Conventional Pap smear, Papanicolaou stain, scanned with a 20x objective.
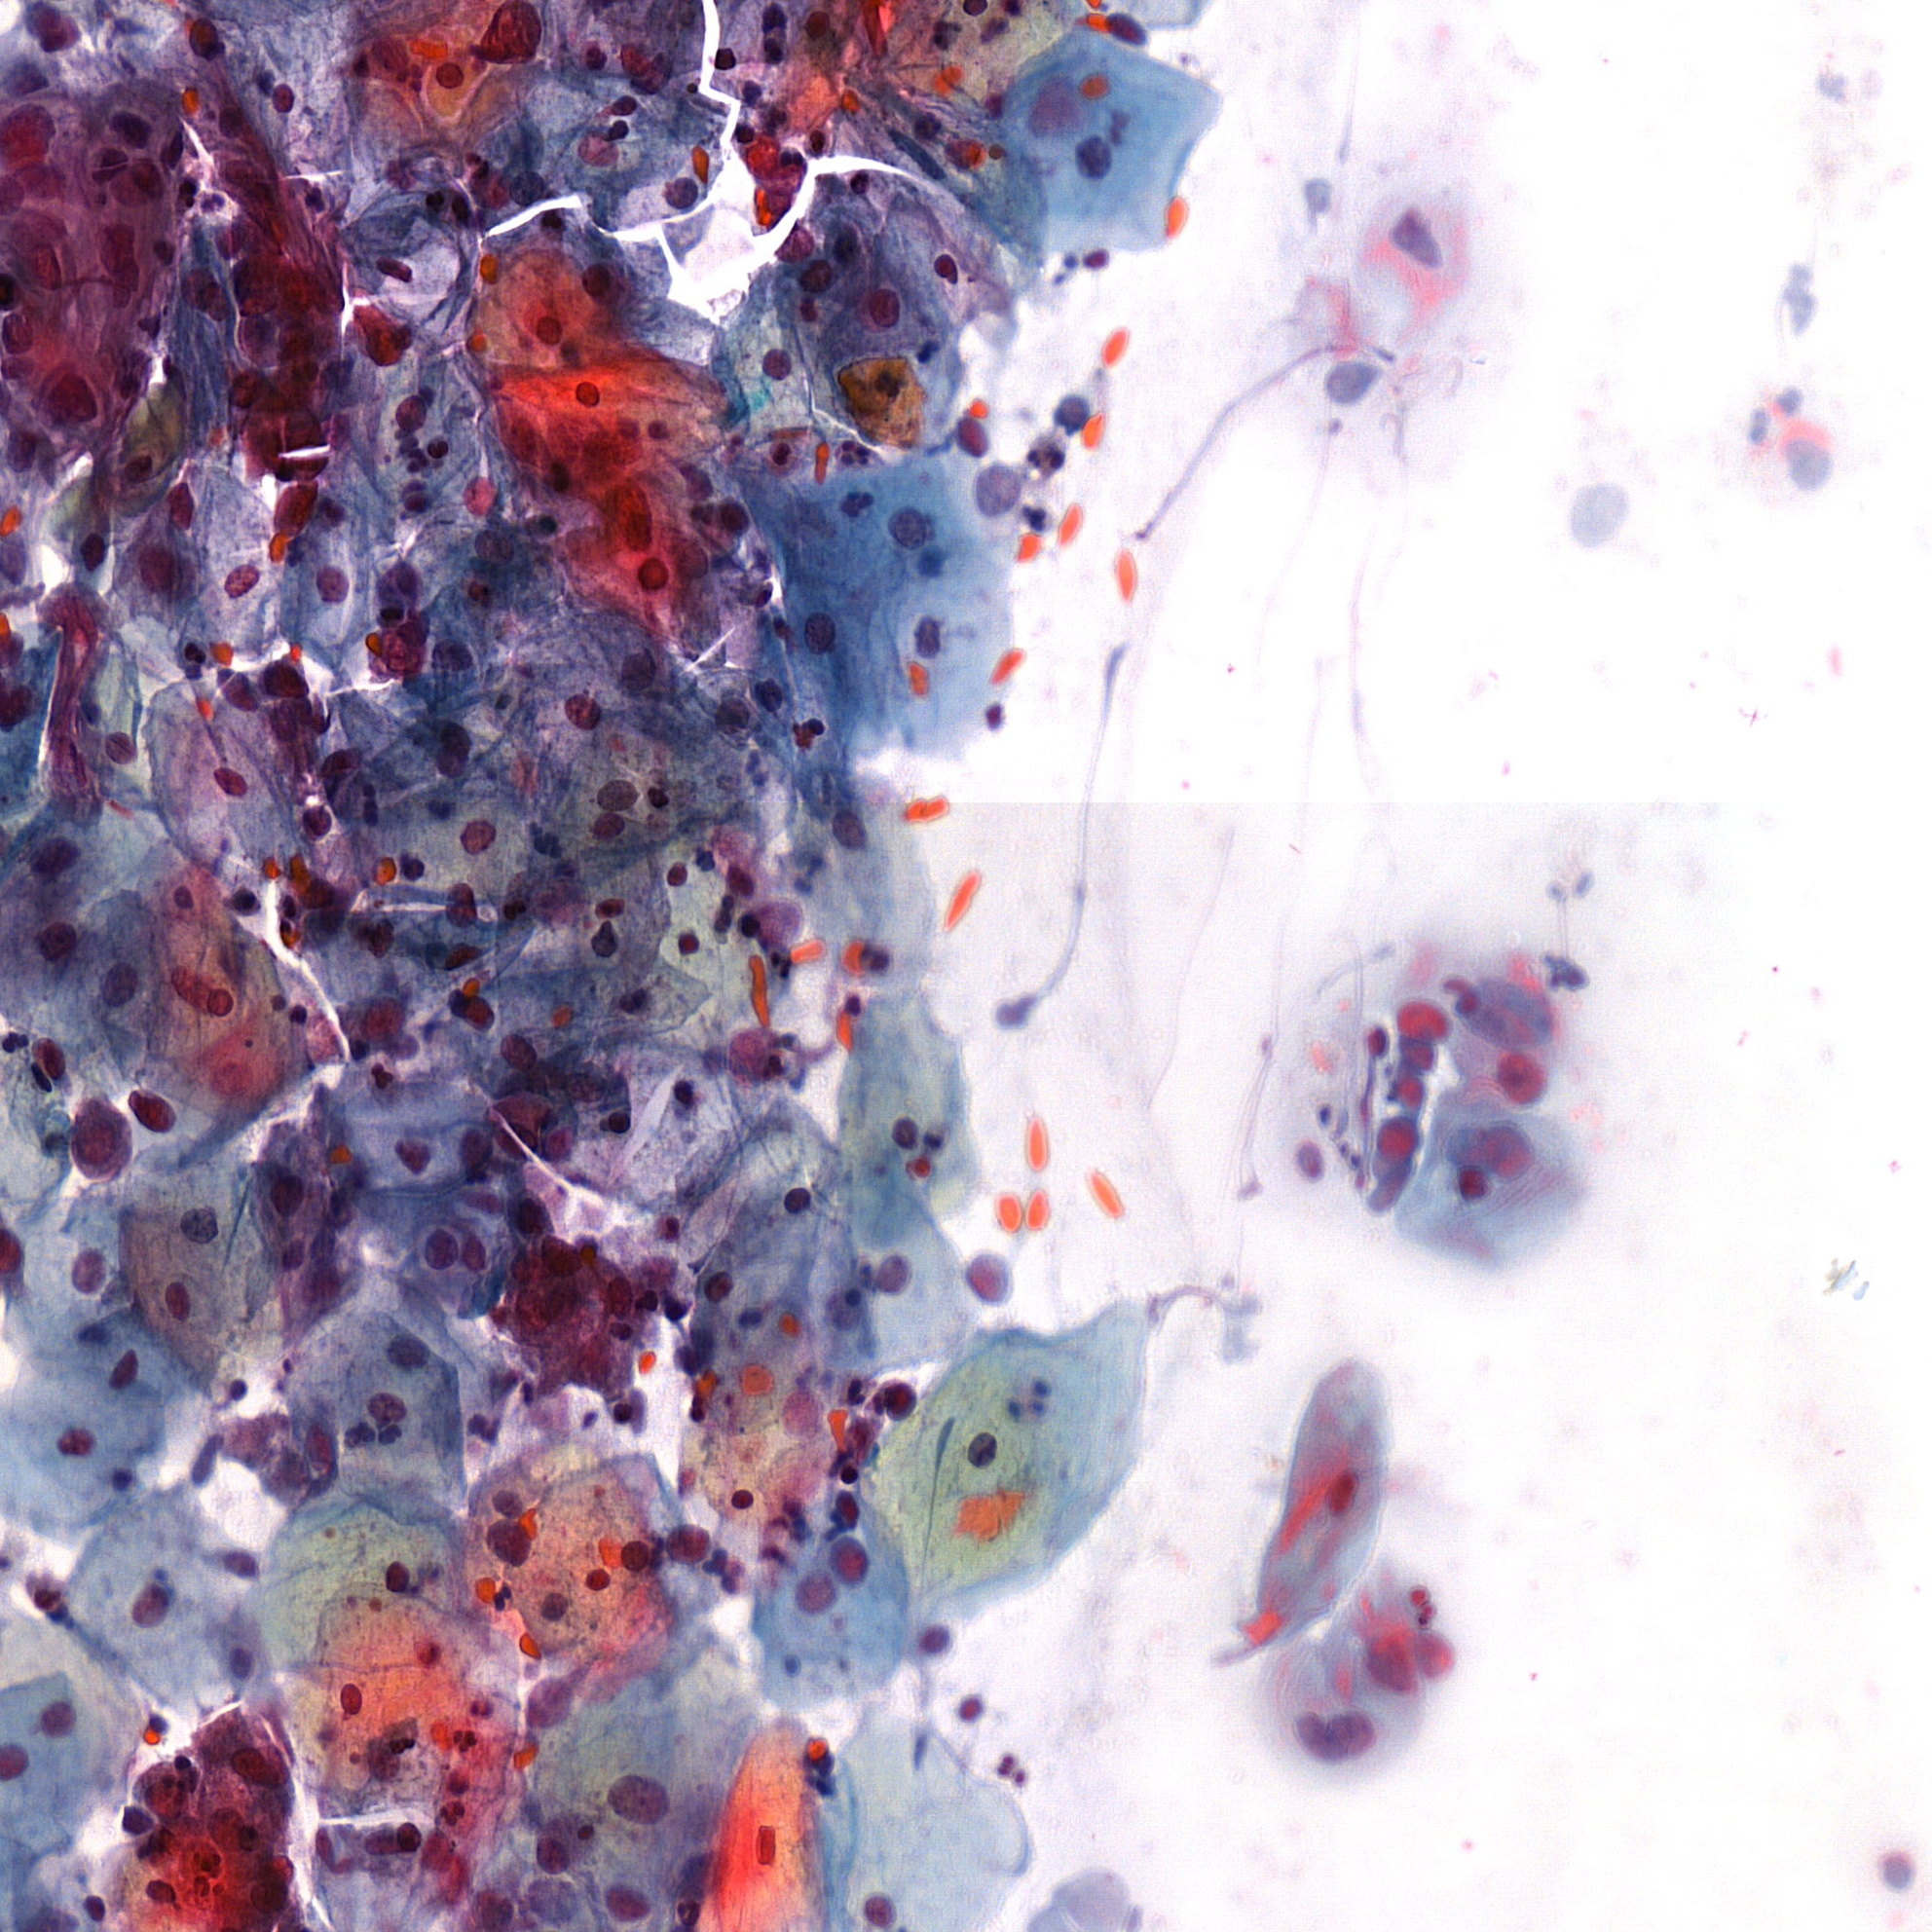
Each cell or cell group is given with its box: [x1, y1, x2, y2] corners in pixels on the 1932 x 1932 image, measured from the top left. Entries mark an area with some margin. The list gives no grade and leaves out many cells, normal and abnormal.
Abnormal cells (epithelial cell abnormality) at [168, 303, 430, 554]
Normal, NILM at [150, 860, 397, 1107]
Normal, NILM at [283, 1217, 508, 1435]